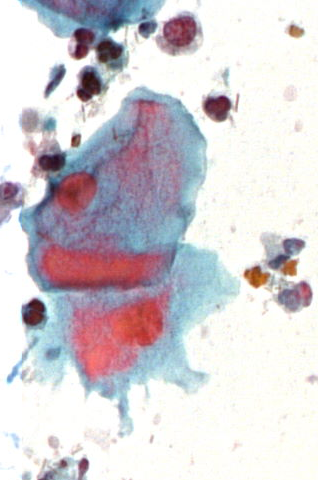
Conventional Pap smear, Papanicolaou stain, scanned with a 20x objective.
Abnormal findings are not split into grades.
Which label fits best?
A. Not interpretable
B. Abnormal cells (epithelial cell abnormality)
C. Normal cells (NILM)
C. Normal cells (NILM)